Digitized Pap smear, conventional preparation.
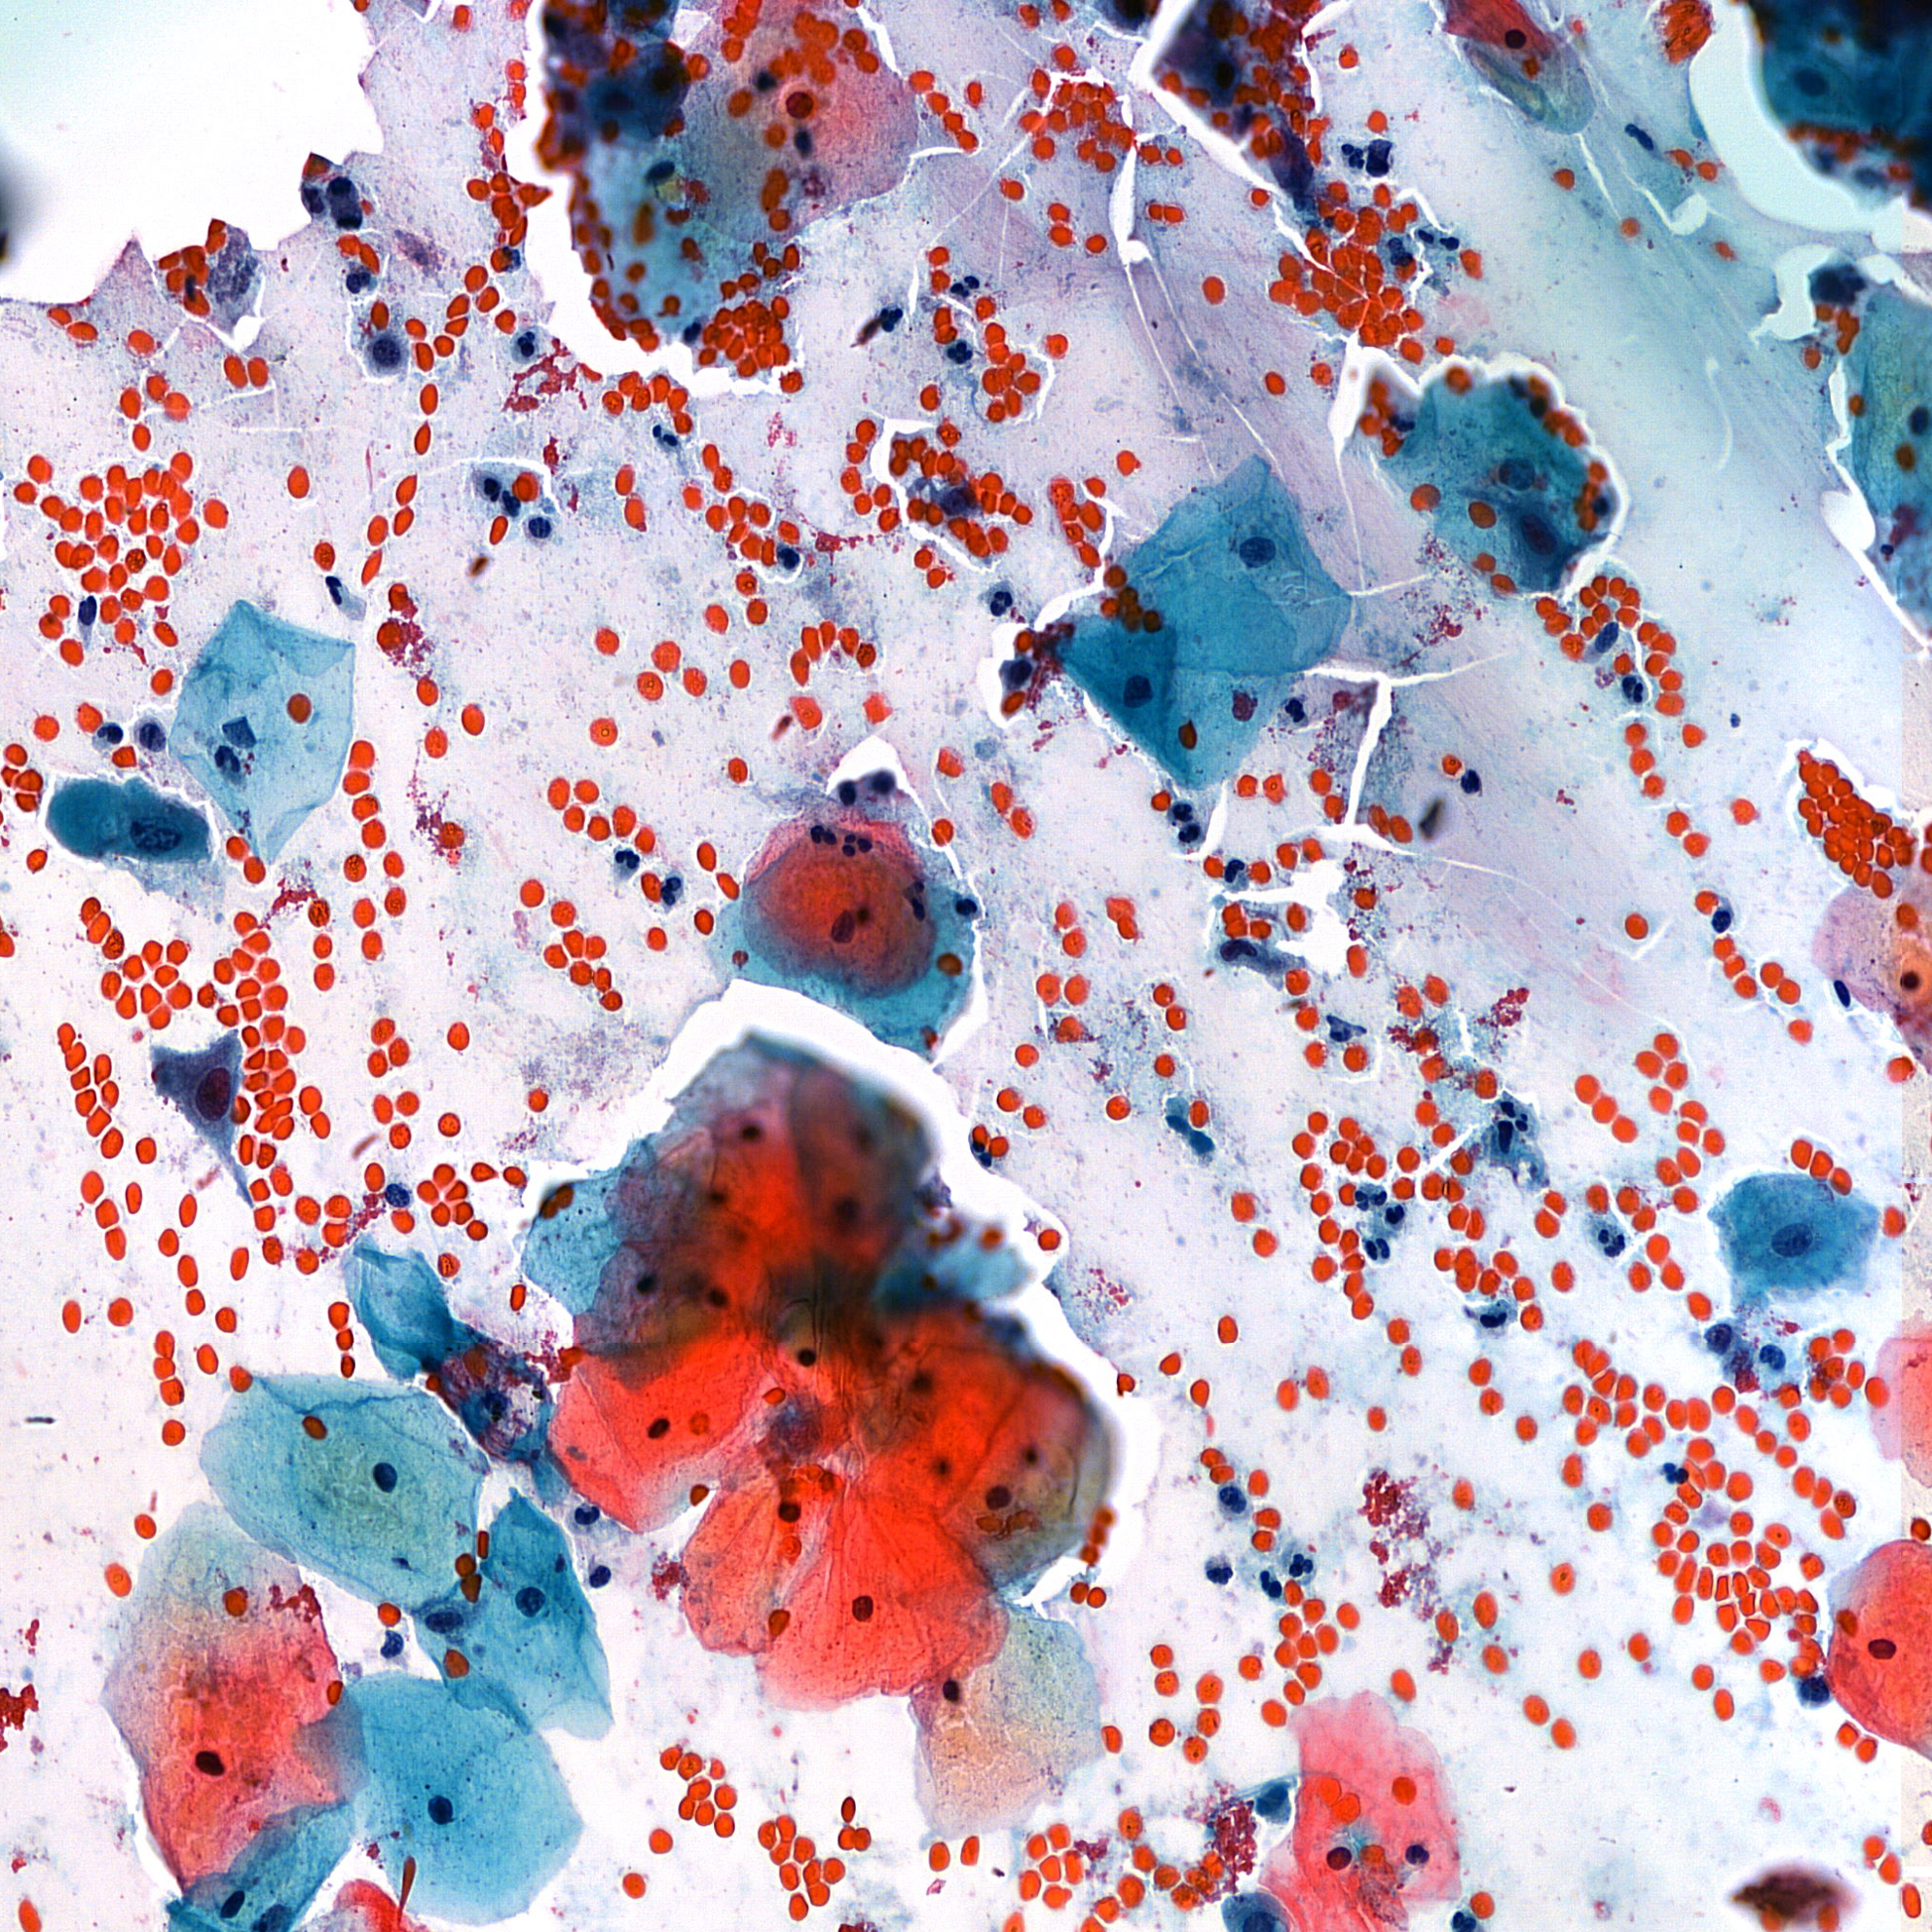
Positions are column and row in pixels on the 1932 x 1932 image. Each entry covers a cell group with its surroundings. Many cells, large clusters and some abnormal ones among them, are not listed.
Abnormal cells (epithelial cell abnormality): column 259, row 1089
Negative for intraepithelial lesion or malignancy (NILM): column 681, row 235; column 1499, row 488; column 846, row 921; column 1791, row 1245; column 1859, row 1397; column 1867, row 1654